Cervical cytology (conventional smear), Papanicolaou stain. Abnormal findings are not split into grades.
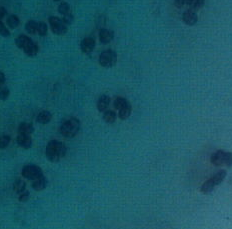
Classified as not suitable for evaluation.